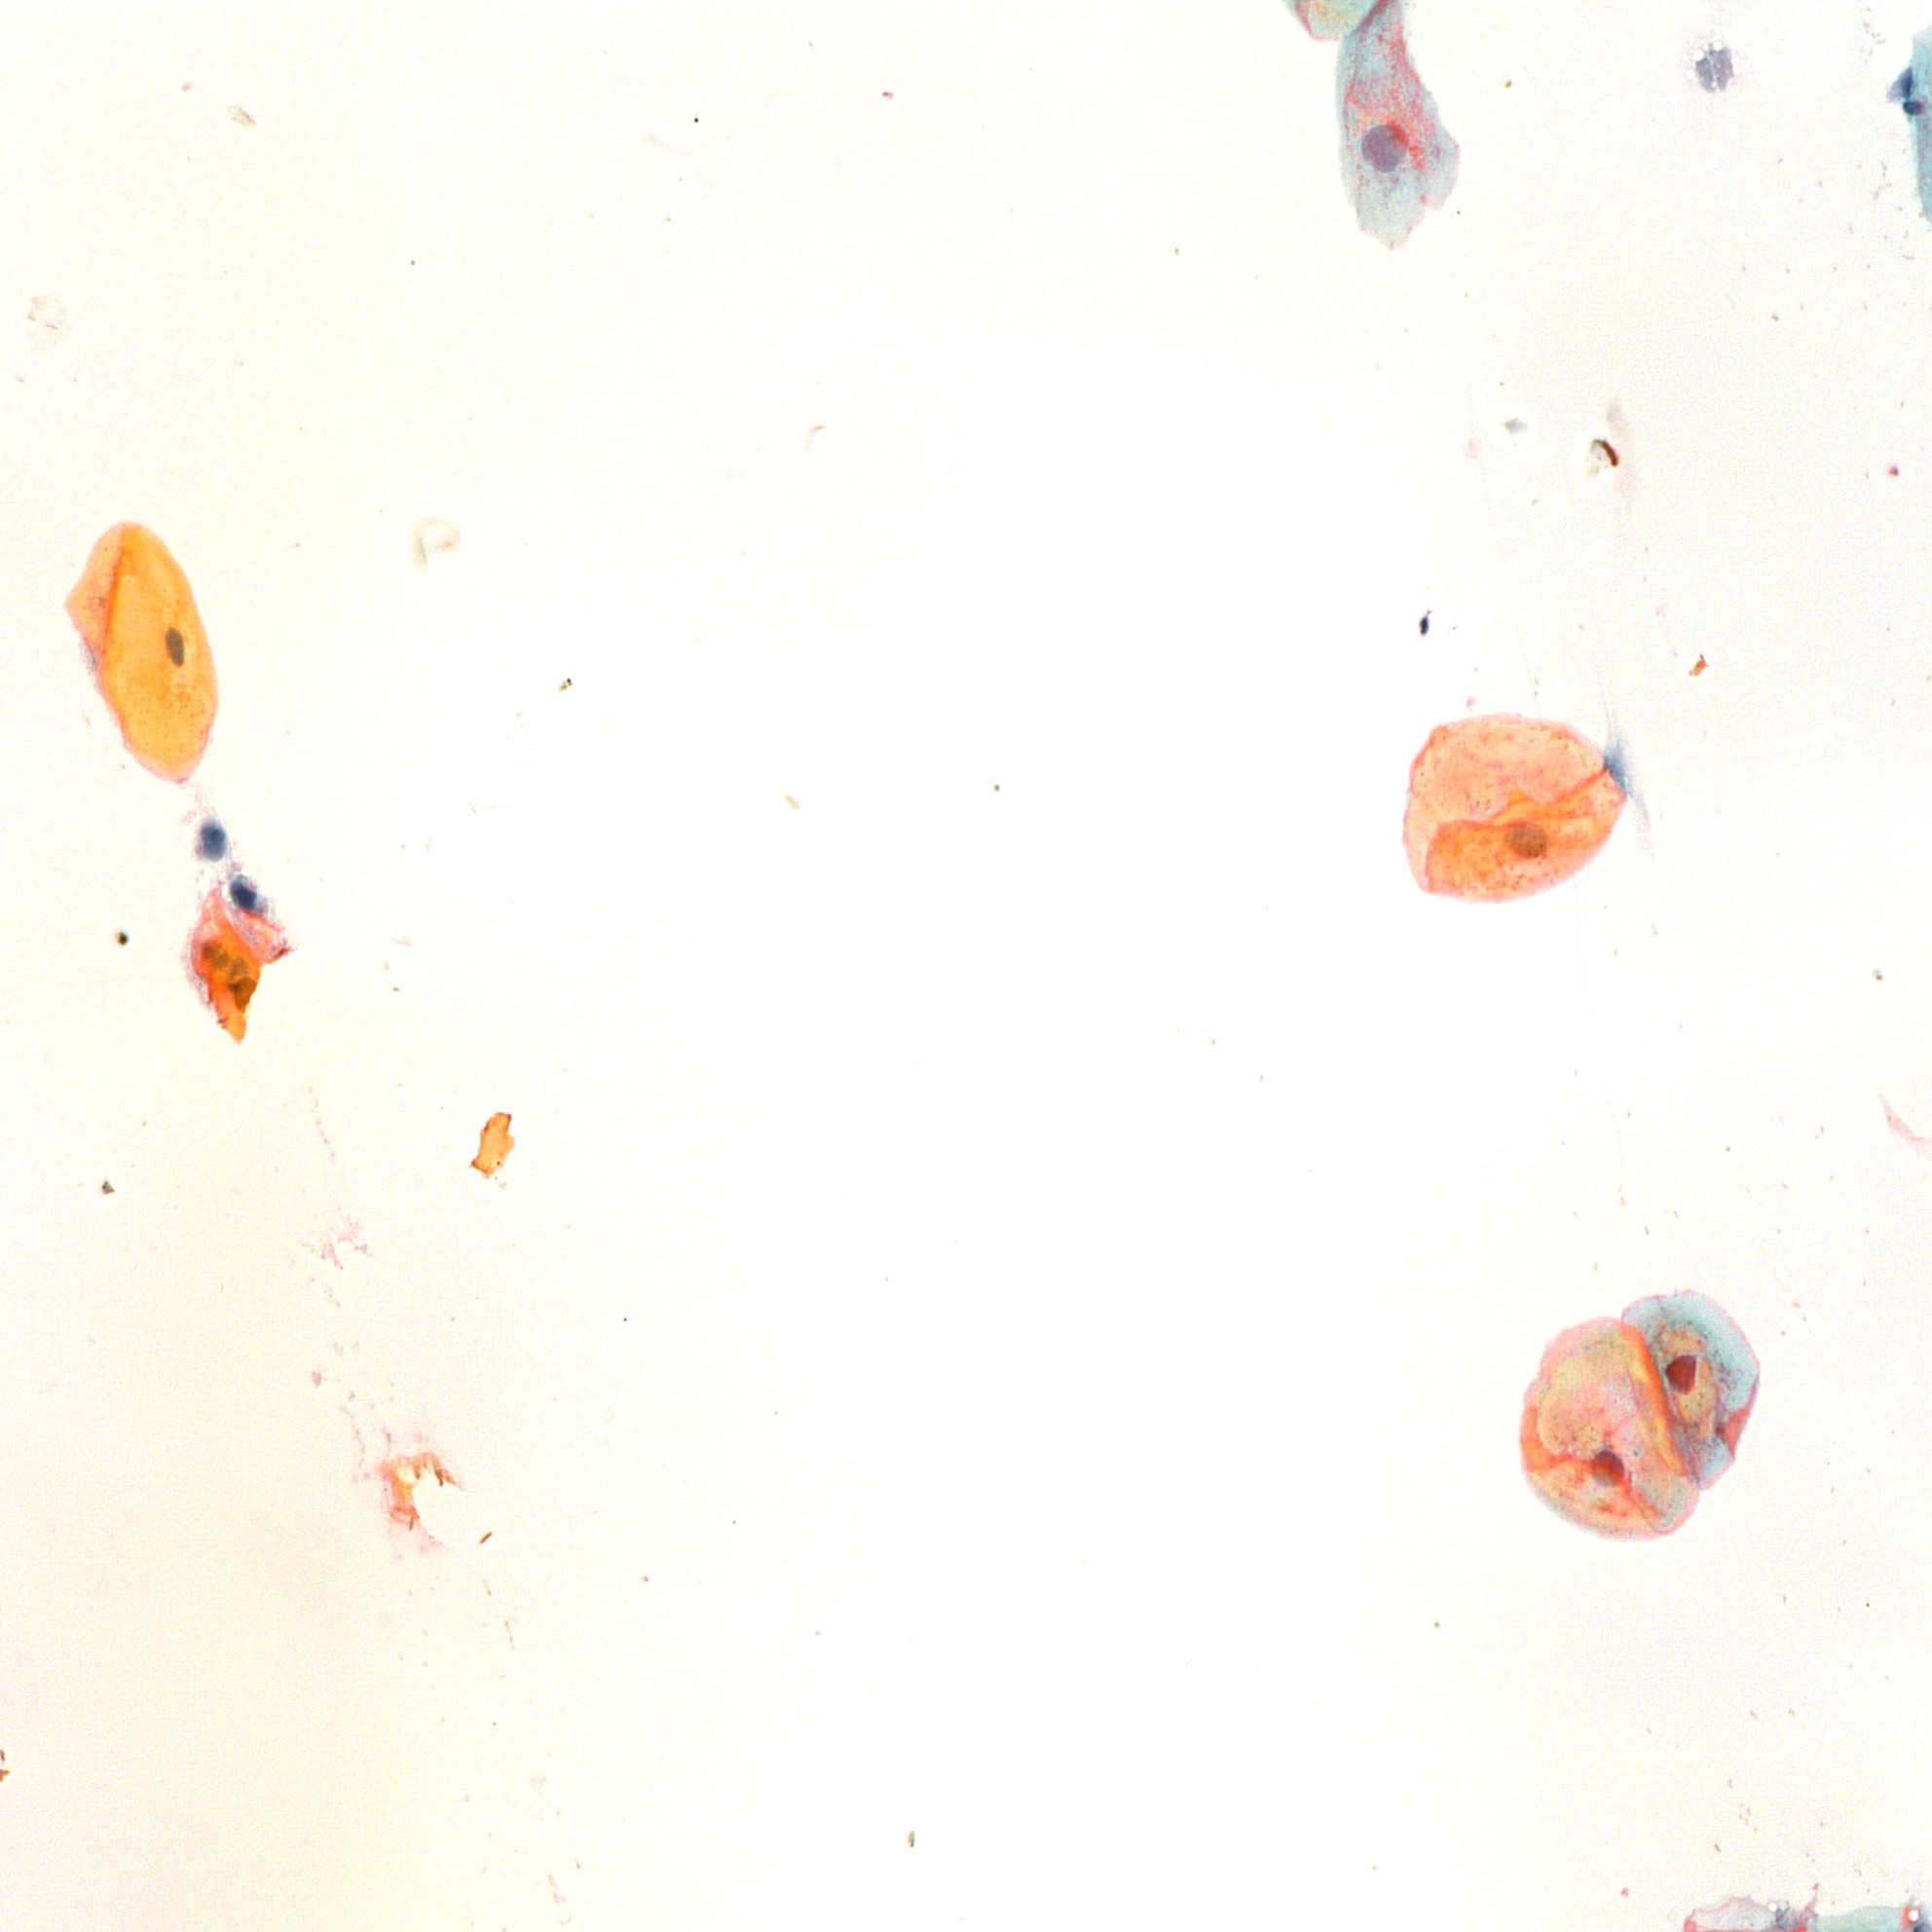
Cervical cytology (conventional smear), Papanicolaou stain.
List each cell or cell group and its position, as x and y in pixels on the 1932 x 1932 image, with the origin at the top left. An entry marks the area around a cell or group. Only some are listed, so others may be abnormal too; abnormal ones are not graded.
1. Abnormal epithelial cells: x=1417, y=169
2. Normal, NILM: x=143, y=642
3. Normal, NILM: x=1516, y=801
4. Normal, NILM: x=1633, y=1430